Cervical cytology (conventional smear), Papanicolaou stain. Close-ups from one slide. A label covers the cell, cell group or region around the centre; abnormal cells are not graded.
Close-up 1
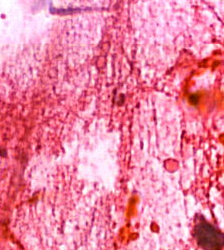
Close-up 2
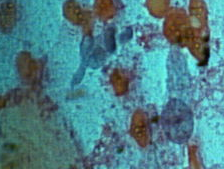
Close-up 1: not interpretable
Close-up 2: not interpretable